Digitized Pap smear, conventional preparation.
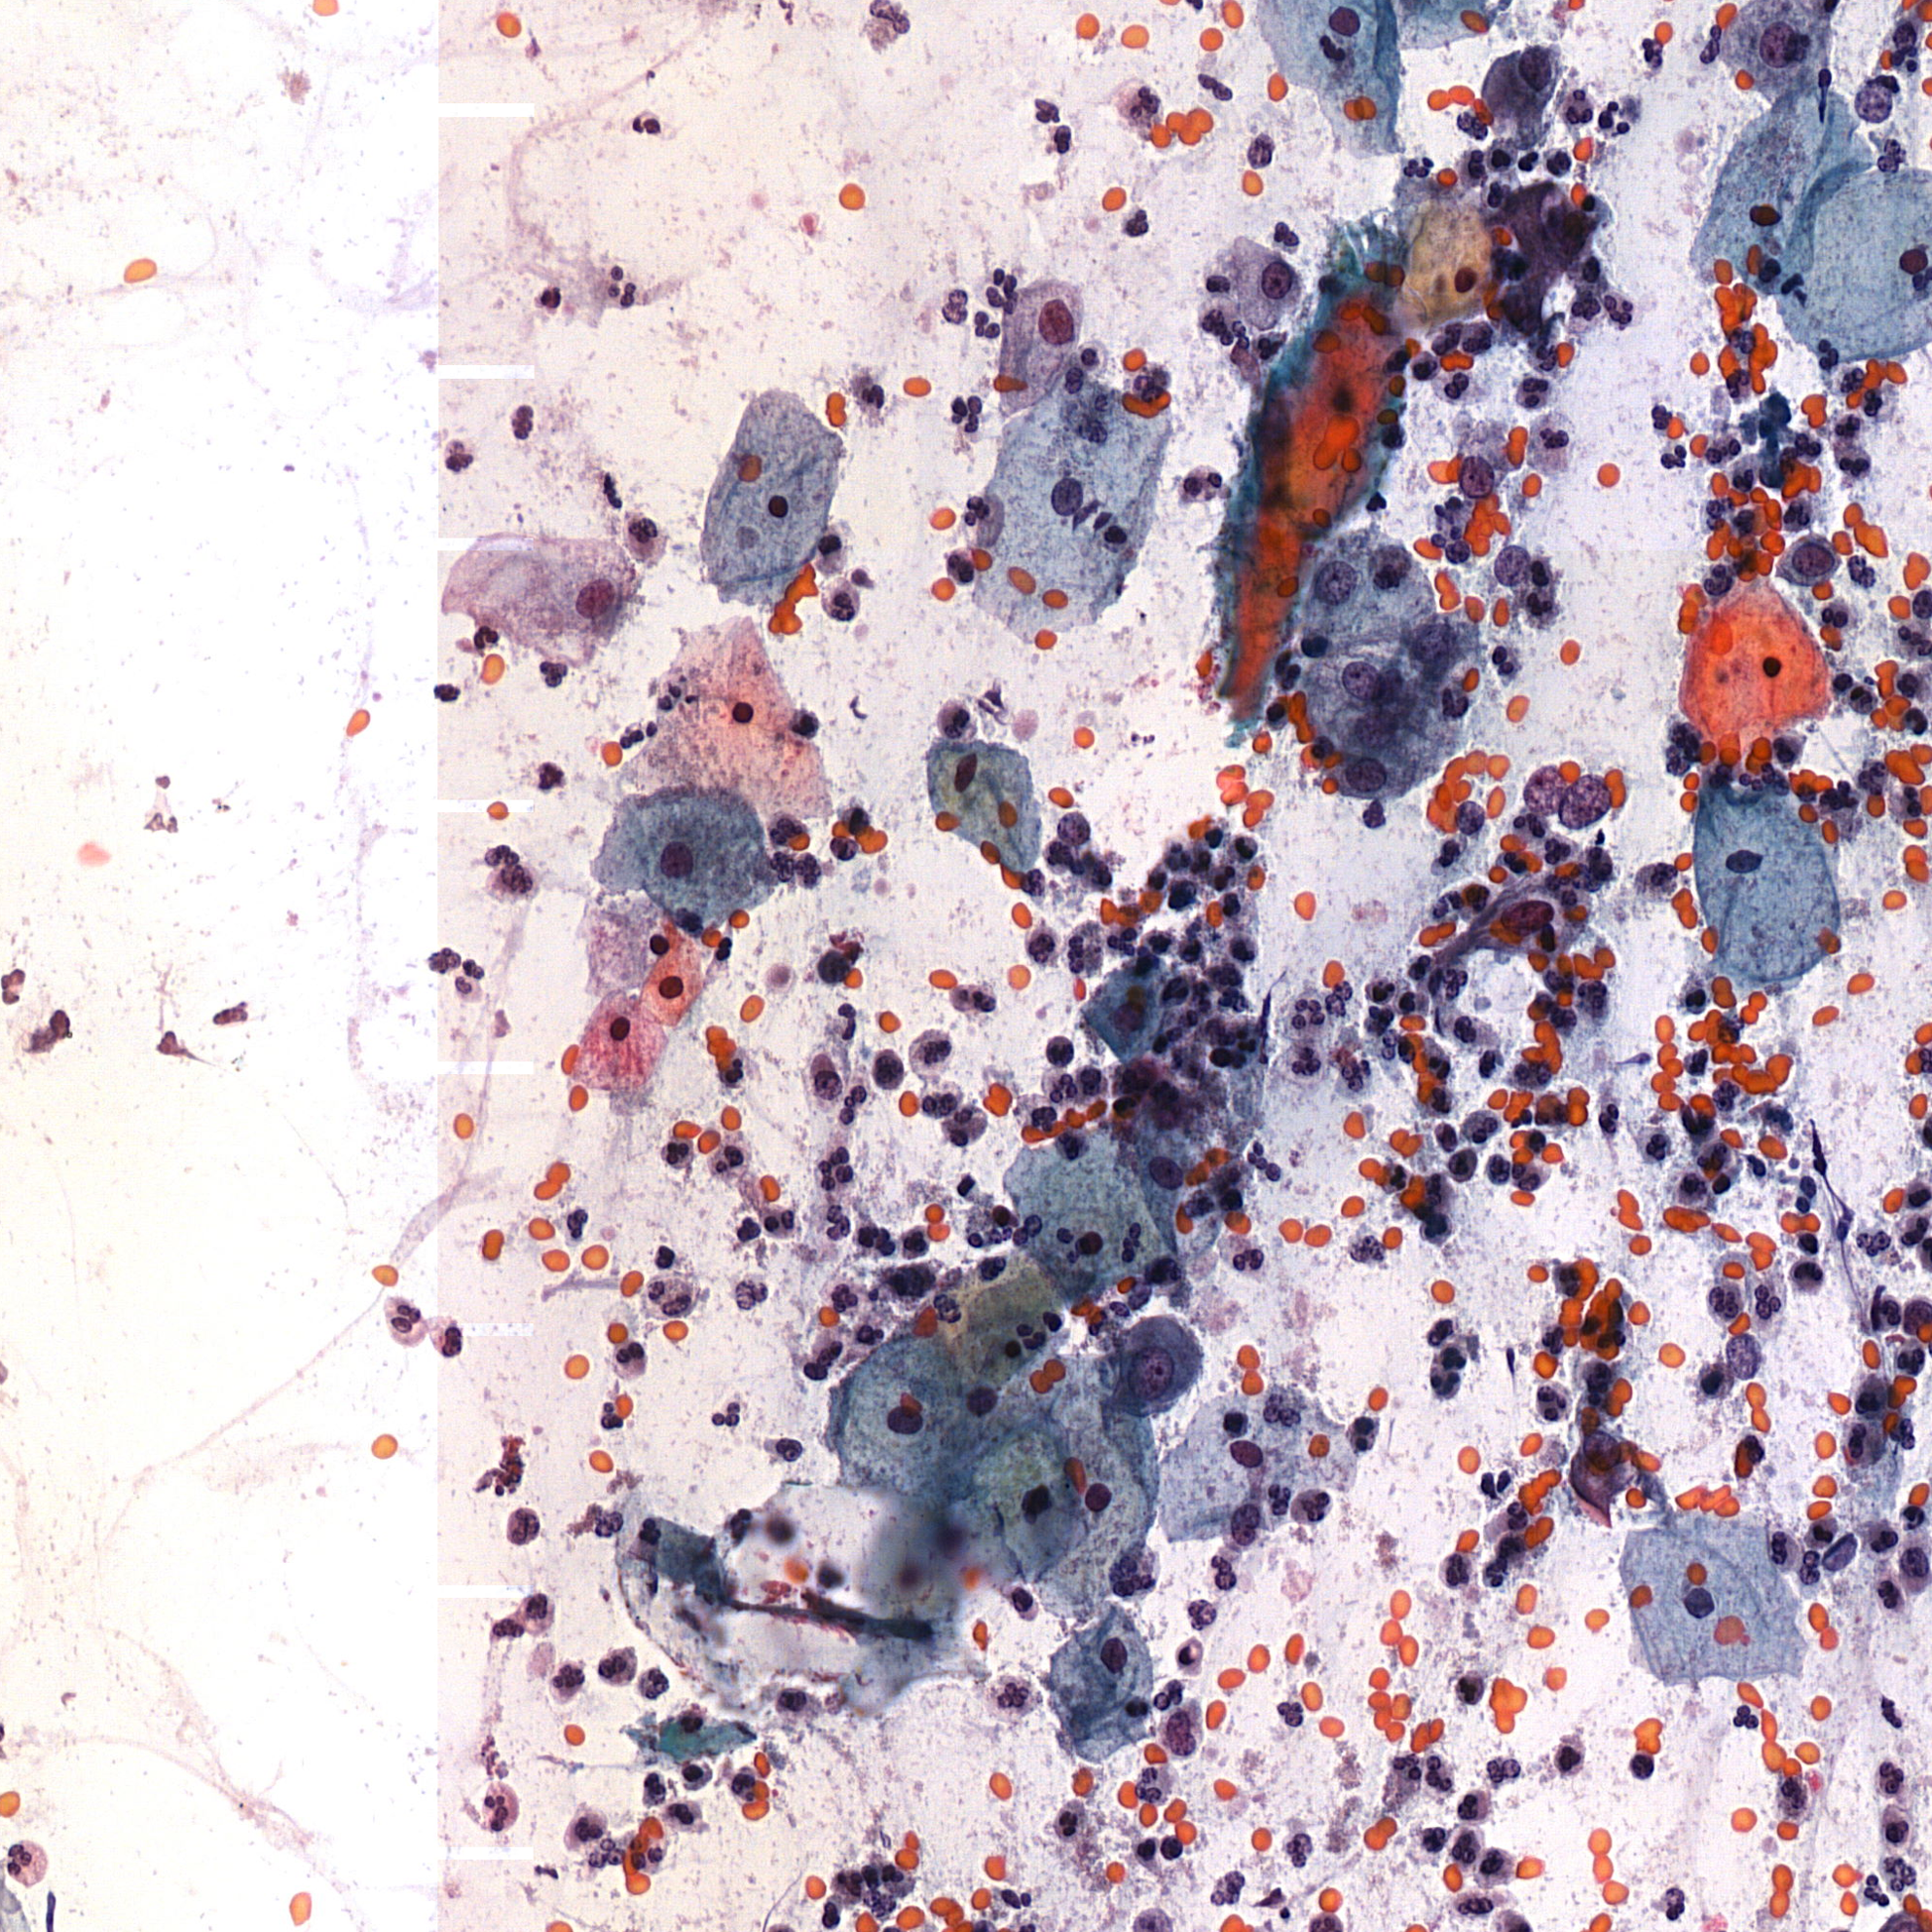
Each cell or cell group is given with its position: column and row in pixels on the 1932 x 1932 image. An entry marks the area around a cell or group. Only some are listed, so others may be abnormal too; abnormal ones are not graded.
Epithelial cell abnormality: column 1773, row 35; column 1150, row 1374
Negative for intraepithelial lesion or malignancy (NILM): column 769, row 499; column 533, row 602; column 1755, row 662; column 712, row 787; column 982, row 805; column 1758, row 885; column 1137, row 1006; column 1709, row 1597; column 1106, row 1692
Not interpretable: column 661, row 1549